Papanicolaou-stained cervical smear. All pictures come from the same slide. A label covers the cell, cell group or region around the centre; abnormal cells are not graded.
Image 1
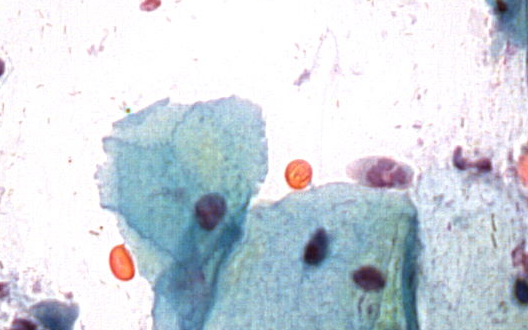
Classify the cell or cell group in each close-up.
Interpretation: normal cells (NILM).
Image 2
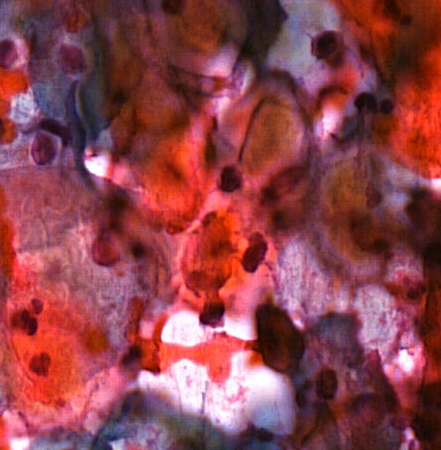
Read as normal cells (NILM).
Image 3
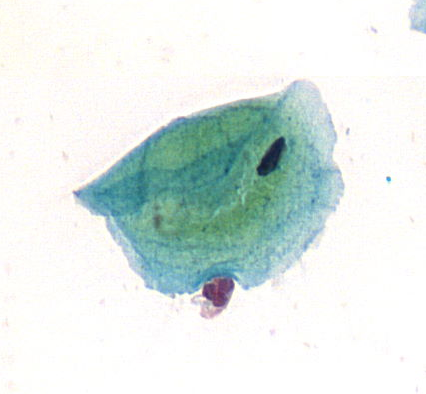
Seen here: normal cells (NILM).
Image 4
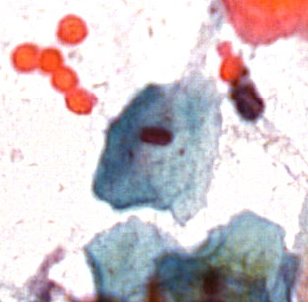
Normal cells (NILM).